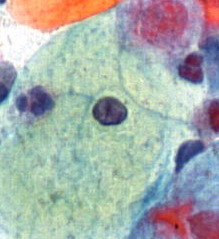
Papanicolaou-stained cervical smear.
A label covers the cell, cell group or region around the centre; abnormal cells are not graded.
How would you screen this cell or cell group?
Seen here: normal, NILM.